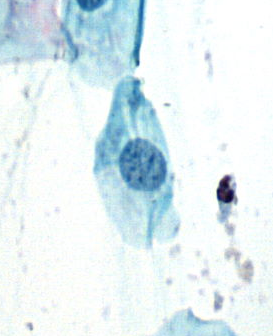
Cervical cytology (conventional smear), Papanicolaou stain.
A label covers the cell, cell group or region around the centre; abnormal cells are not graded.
Screening result: abnormal epithelial cells